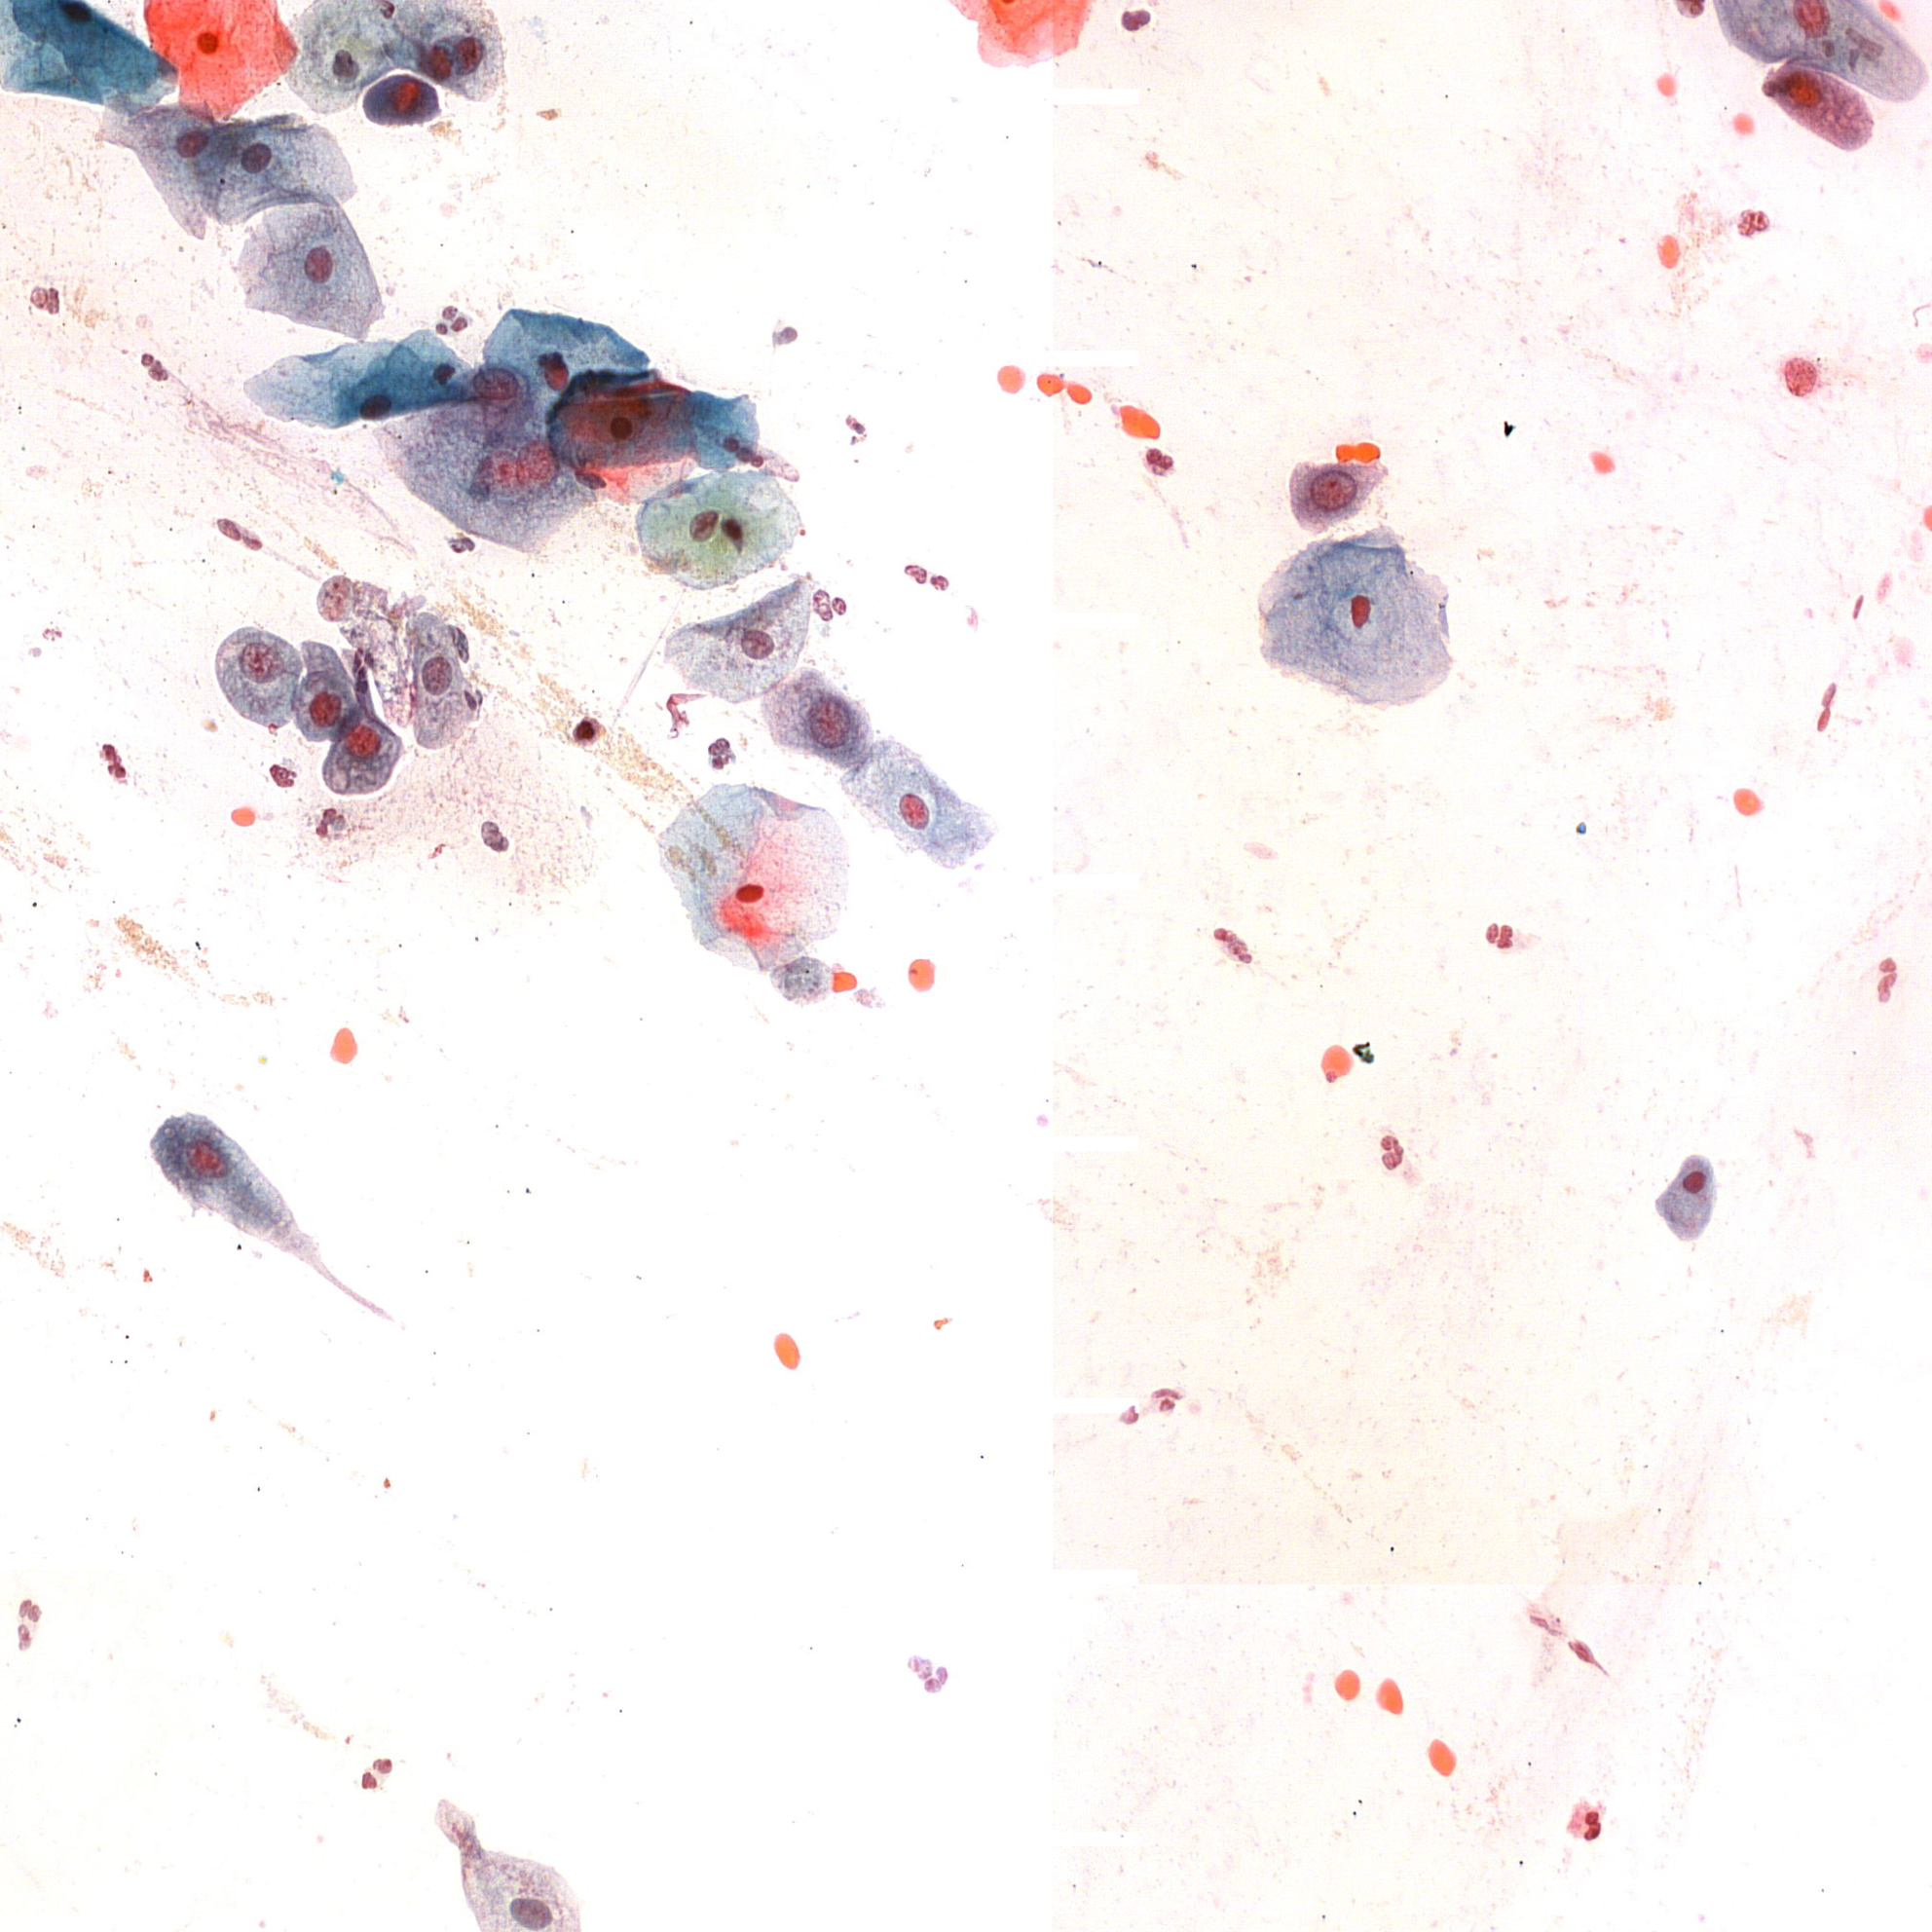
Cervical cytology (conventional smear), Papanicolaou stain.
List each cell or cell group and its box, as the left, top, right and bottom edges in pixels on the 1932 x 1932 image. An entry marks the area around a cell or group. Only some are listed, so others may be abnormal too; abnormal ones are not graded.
1. Normal cells (NILM): left=295, top=0, right=597, bottom=187
2. Abnormal epithelial cells: left=208, top=560, right=425, bottom=795